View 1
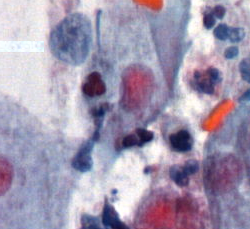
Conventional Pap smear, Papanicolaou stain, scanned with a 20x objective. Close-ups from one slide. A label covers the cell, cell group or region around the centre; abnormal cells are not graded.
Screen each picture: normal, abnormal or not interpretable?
Read as abnormal epithelial cells.
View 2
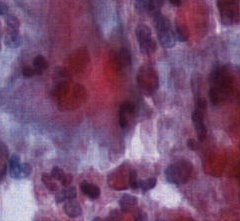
Interpretation: unsuitable for assessment.
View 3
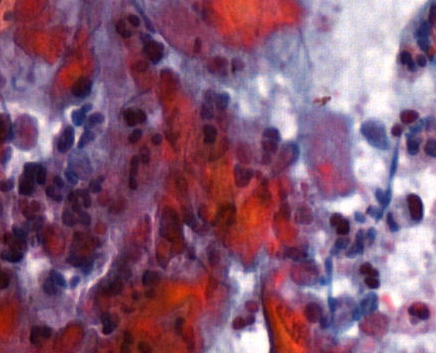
Seen here: unsuitable for assessment.
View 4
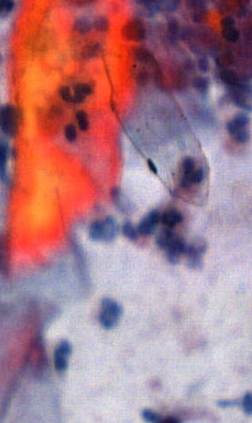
Read as unsuitable for assessment.